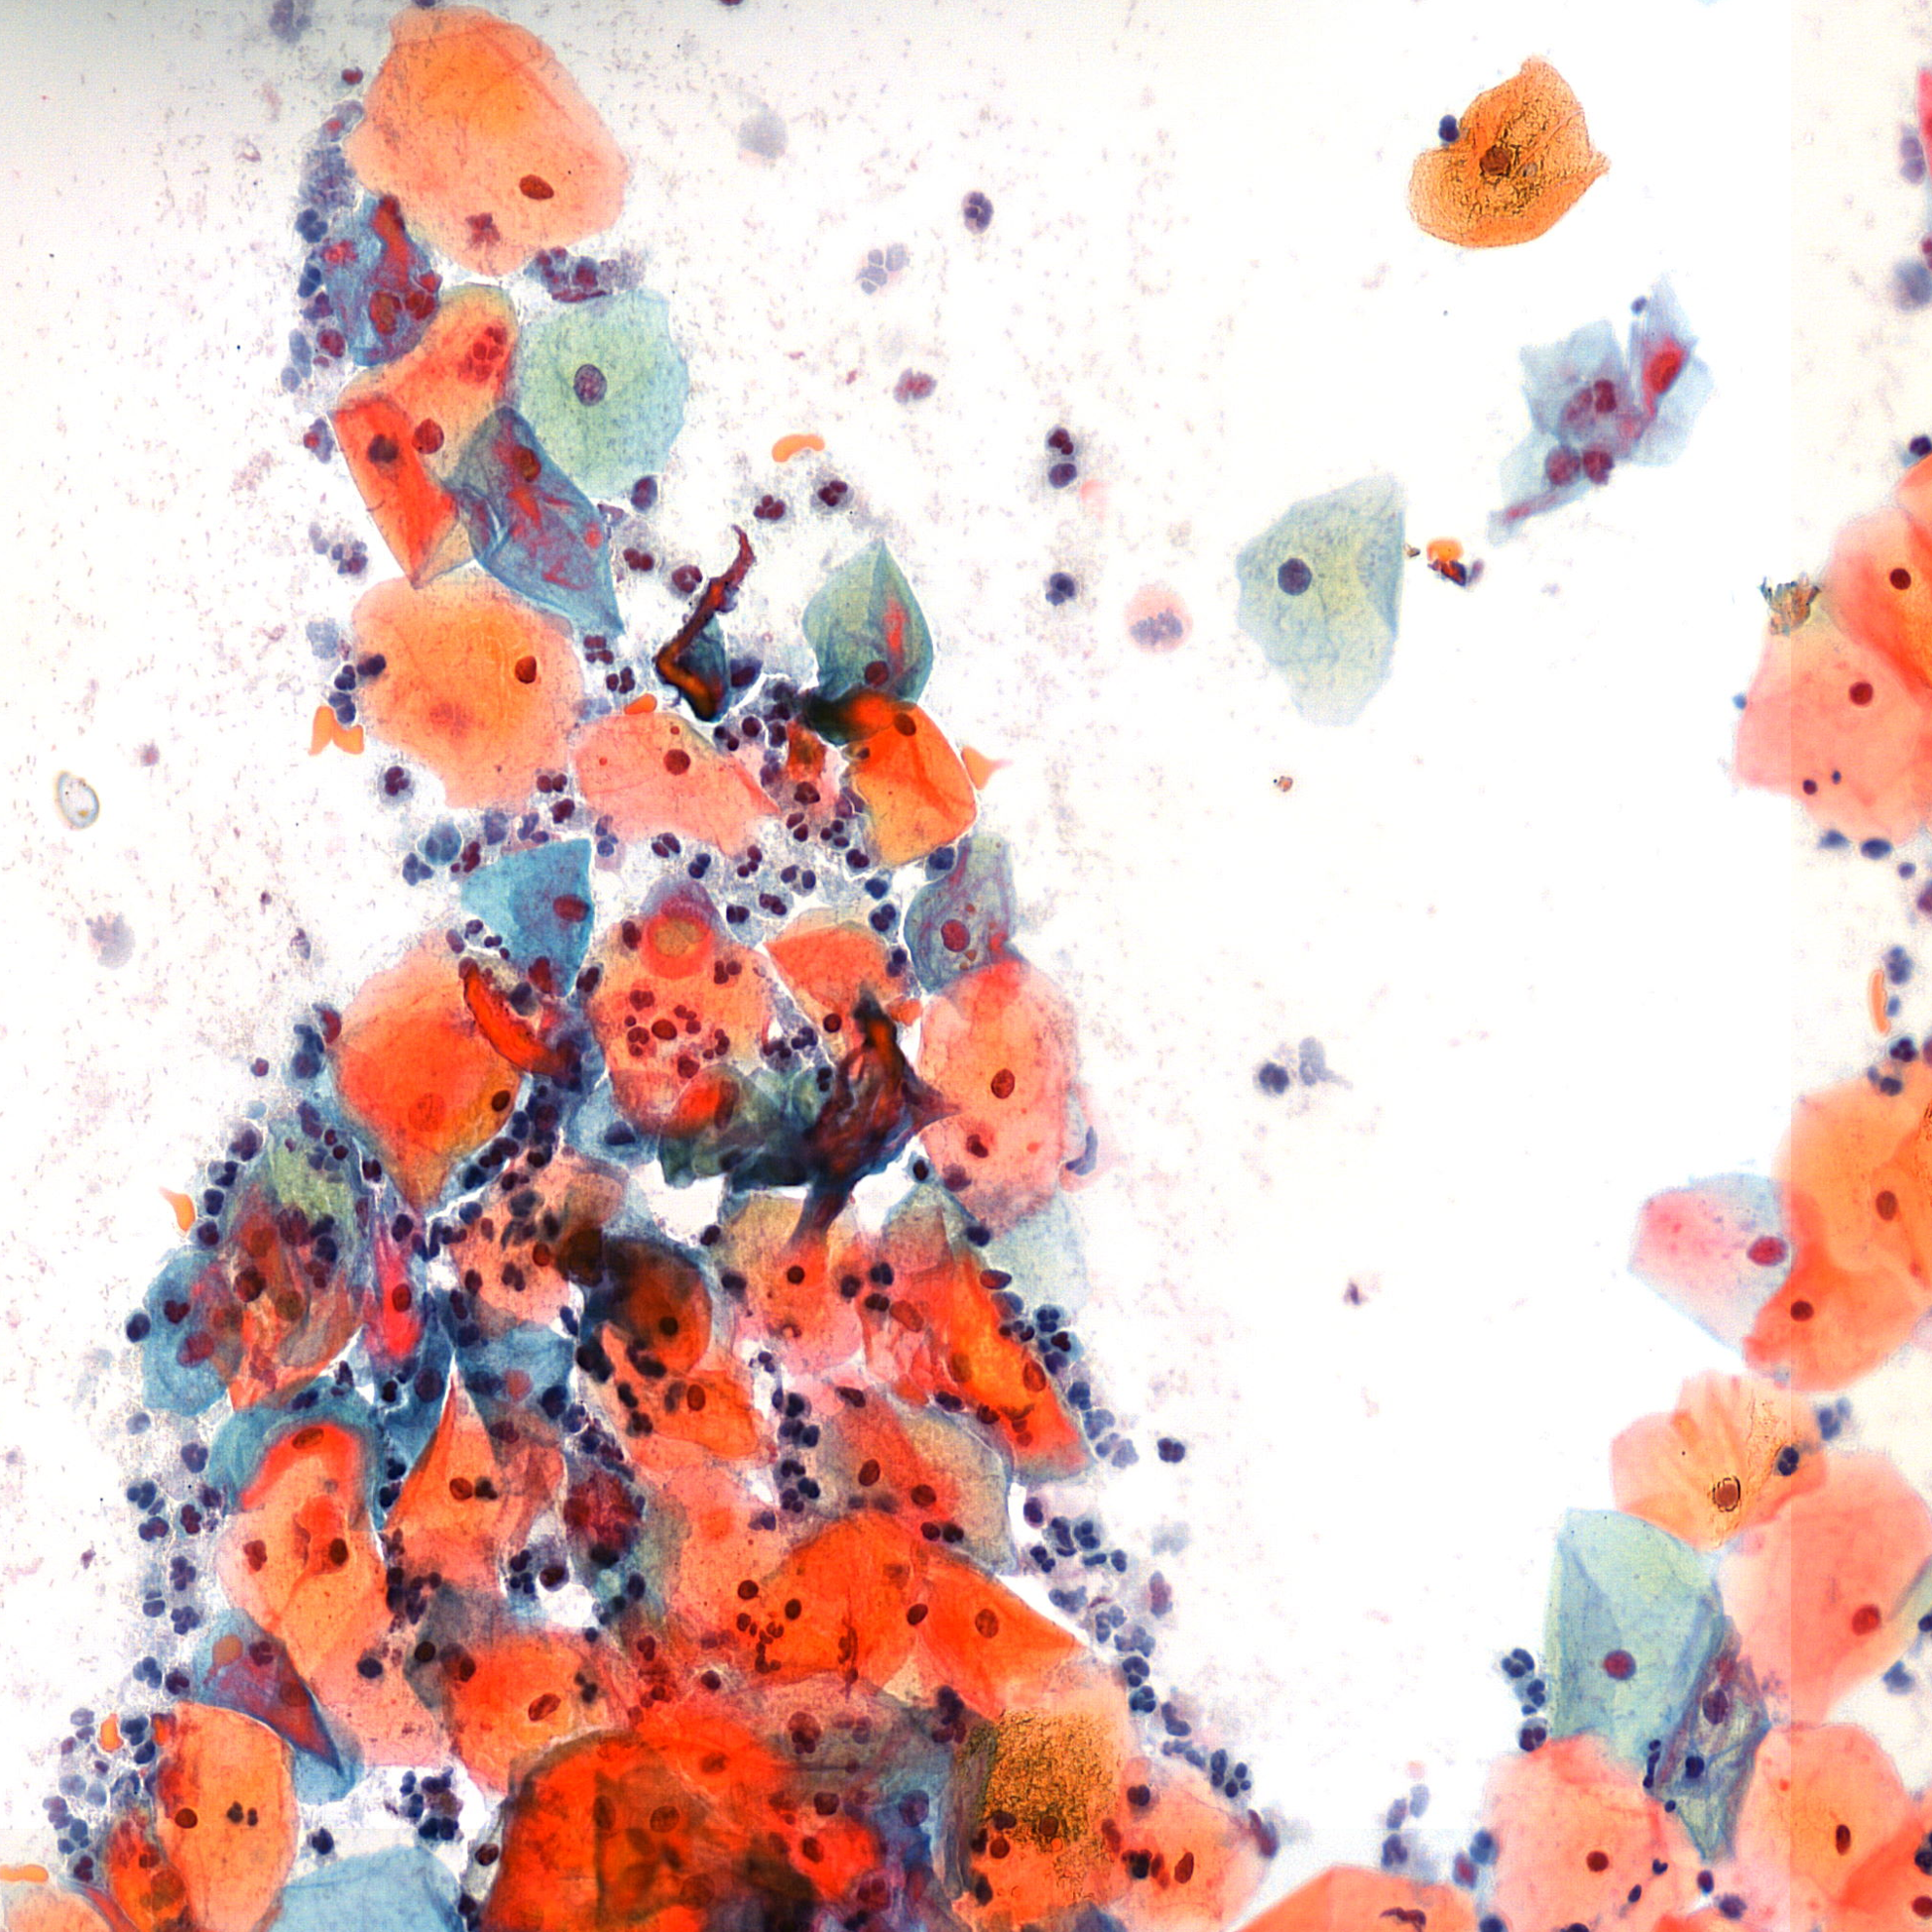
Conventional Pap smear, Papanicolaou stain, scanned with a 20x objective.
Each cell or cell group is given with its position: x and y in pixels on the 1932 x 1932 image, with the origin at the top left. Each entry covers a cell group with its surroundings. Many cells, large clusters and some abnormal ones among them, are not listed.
Negative for intraepithelial lesion or malignancy (NILM): x=1613, y=412; x=531, y=527; x=1378, y=561; x=873, y=632; x=971, y=883; x=528, y=922; x=531, y=1429; x=982, y=1509; x=887, y=1762; x=367, y=1894